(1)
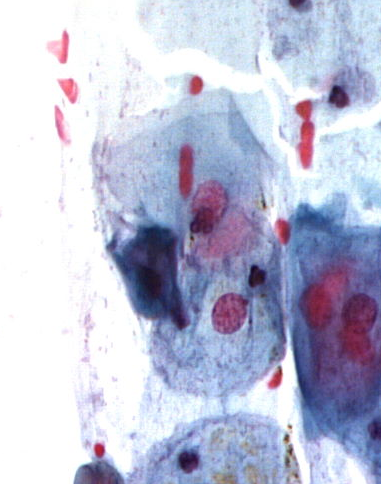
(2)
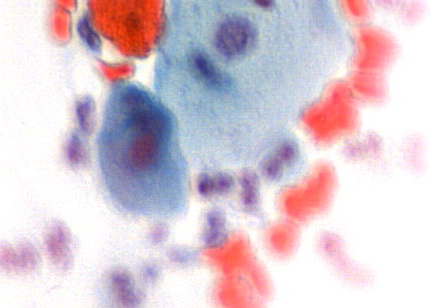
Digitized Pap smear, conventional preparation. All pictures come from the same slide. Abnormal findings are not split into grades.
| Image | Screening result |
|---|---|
| 1 | negative for intraepithelial lesion or malignancy (NILM) |
| 2 | unsuitable for assessment |